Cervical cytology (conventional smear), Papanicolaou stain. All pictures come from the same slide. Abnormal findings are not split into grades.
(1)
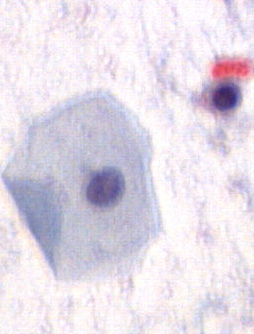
Screening result: not interpretable
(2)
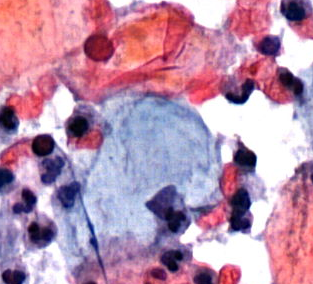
Screening result: no epithelial abnormality (NILM)
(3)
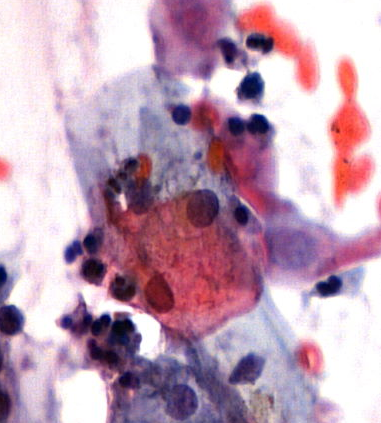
Screening result: no epithelial abnormality (NILM)